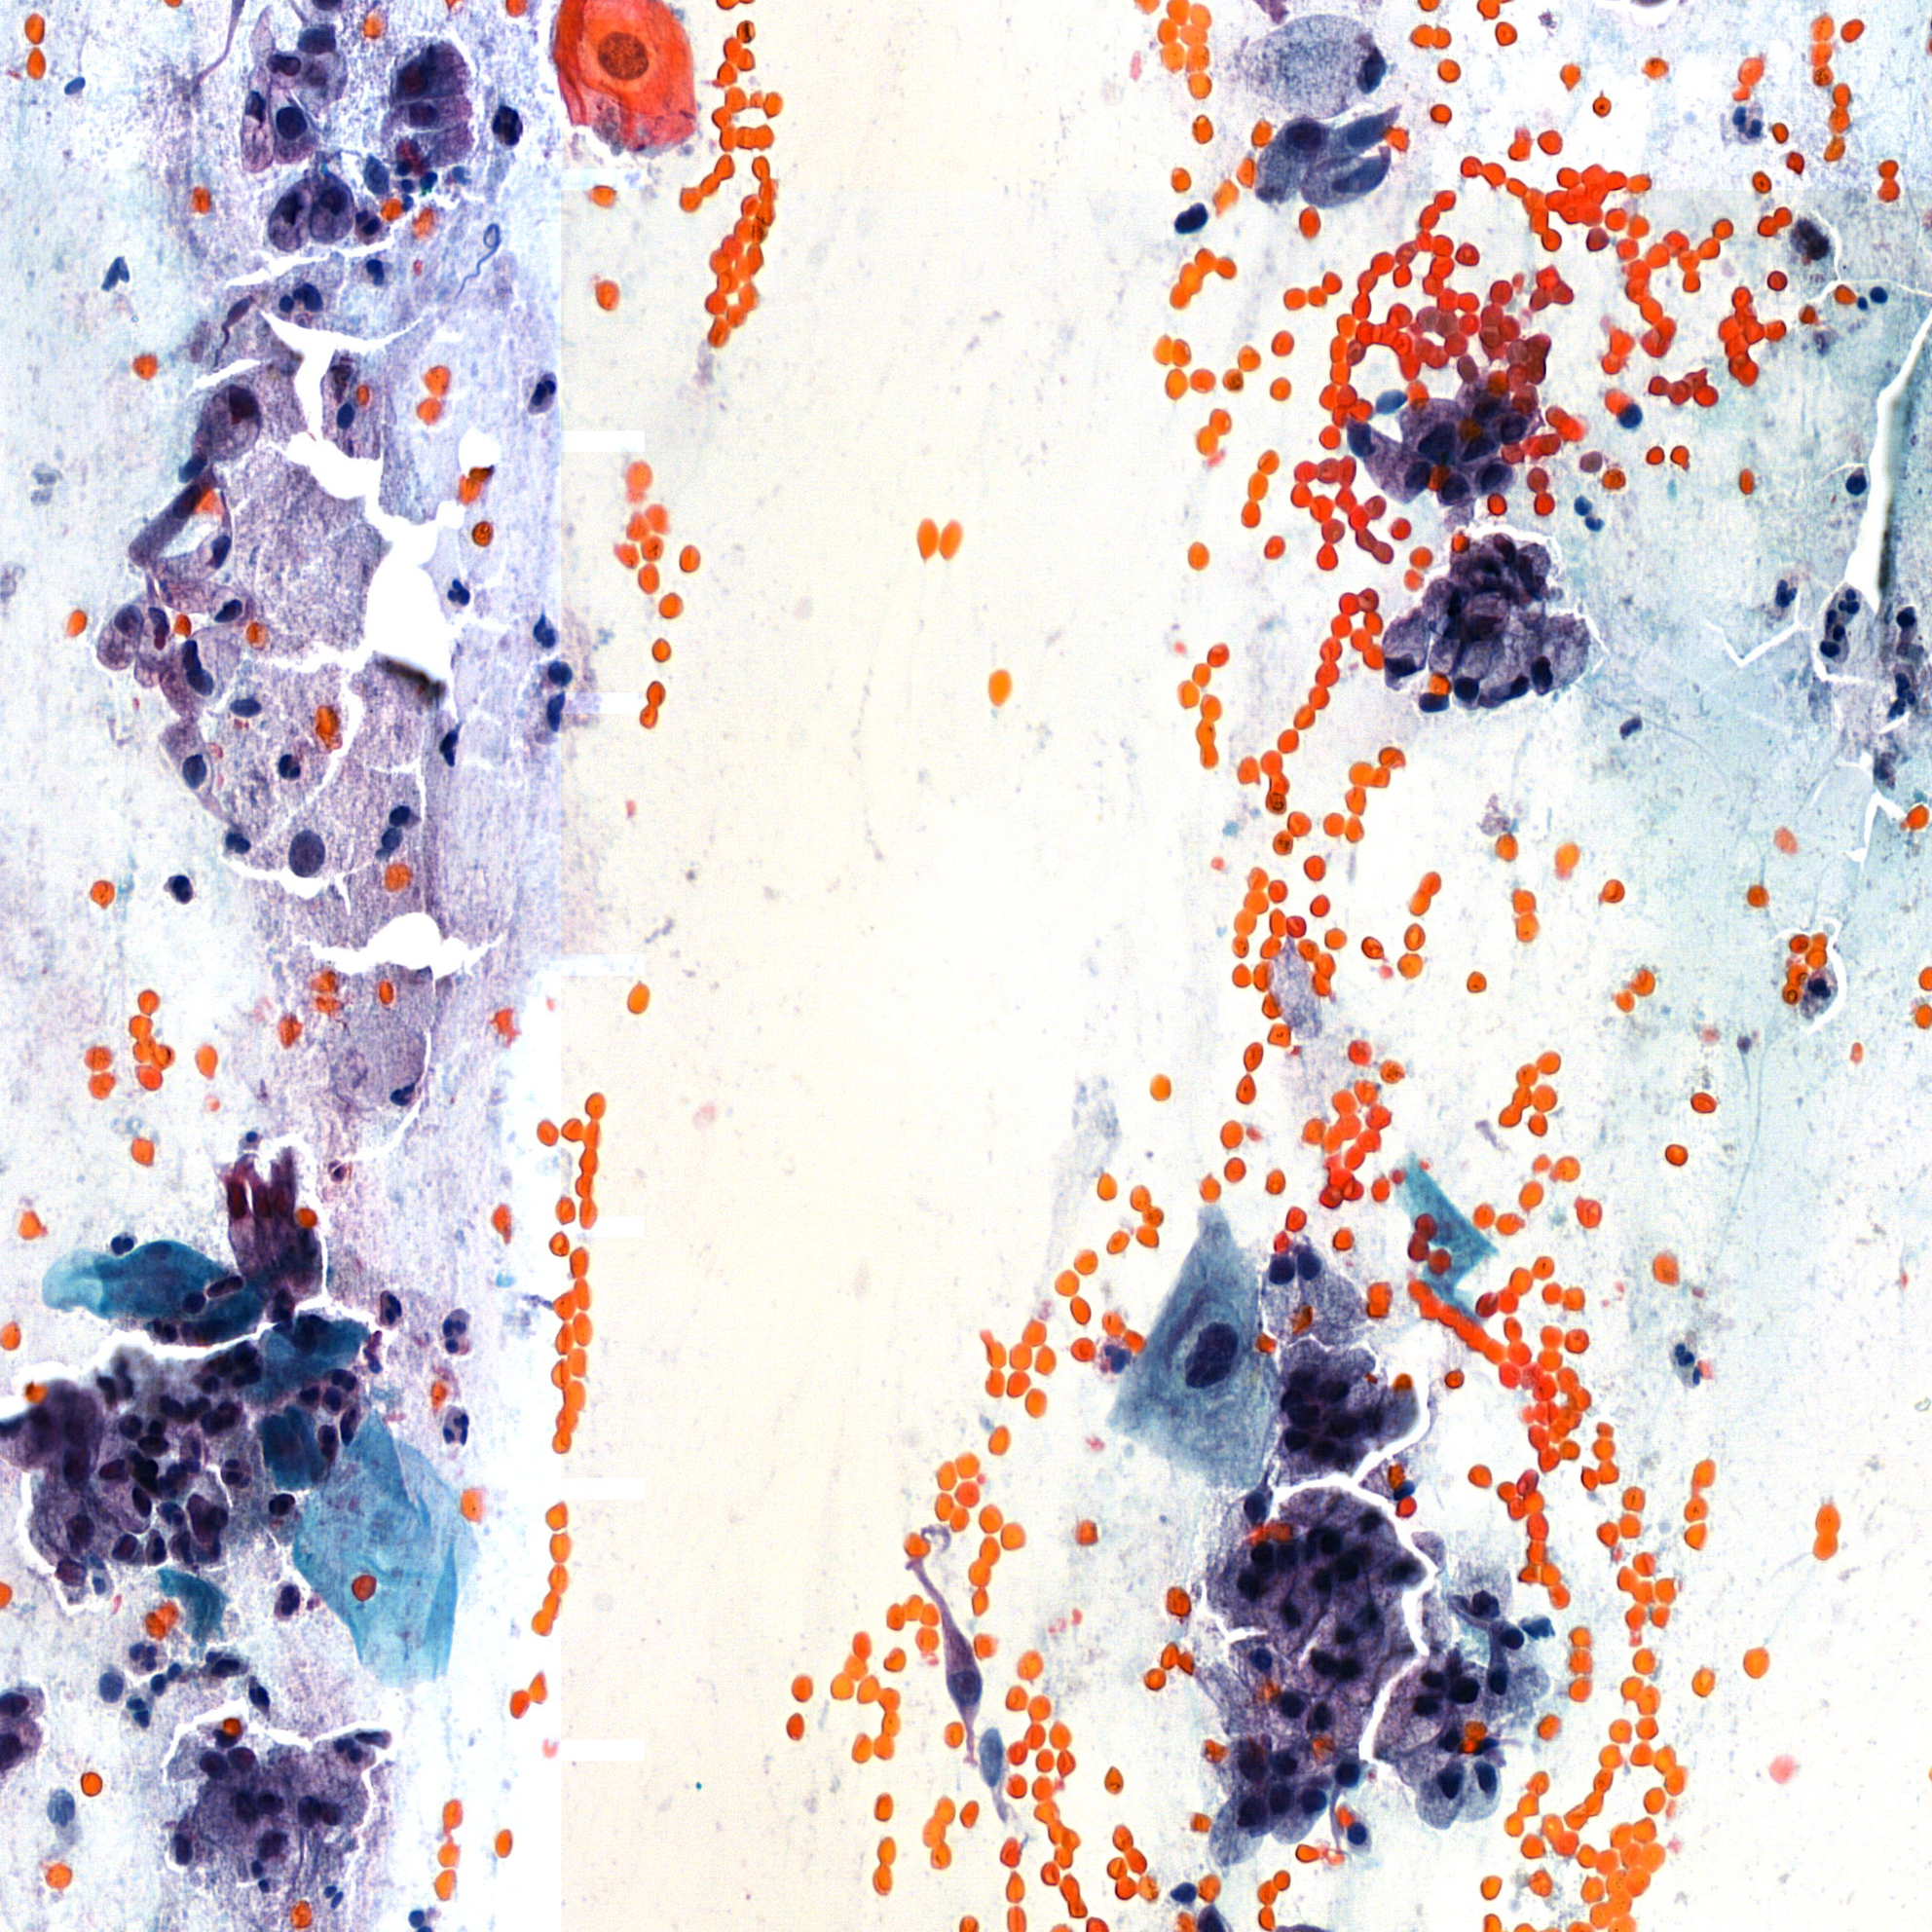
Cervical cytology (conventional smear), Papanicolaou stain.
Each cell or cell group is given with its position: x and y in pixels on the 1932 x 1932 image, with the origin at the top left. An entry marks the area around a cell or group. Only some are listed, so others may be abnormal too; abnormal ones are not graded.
1. Normal cells (NILM): x=424, y=57
2. Abnormal cells (epithelial cell abnormality): x=623, y=85
3. Normal cells (NILM): x=1324, y=139
4. Normal cells (NILM): x=1468, y=434
5. Normal cells (NILM): x=1470, y=619
6. Normal cells (NILM): x=133, y=650
7. Abnormal cells (epithelial cell abnormality): x=1922, y=879
8. Abnormal cells (epithelial cell abnormality): x=391, y=1030
9. Normal cells (NILM): x=169, y=1282
10. Normal cells (NILM): x=295, y=1344
11. Normal cells (NILM): x=96, y=1417
12. Normal cells (NILM): x=381, y=1538
13. Normal cells (NILM): x=1286, y=1746